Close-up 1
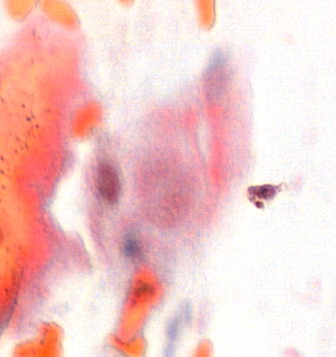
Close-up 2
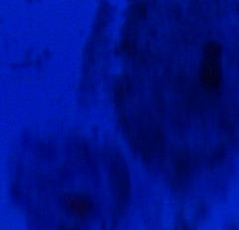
Cervical cytology (conventional smear), Papanicolaou stain.
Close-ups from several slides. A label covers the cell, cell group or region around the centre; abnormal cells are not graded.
{"close-up_1": "not interpretable", "close-up_2": "not interpretable"}